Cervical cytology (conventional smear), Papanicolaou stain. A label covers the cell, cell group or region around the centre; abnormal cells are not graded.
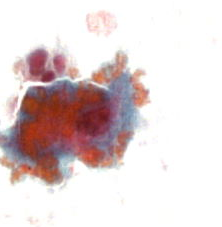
{"screening_result": "not interpretable"}